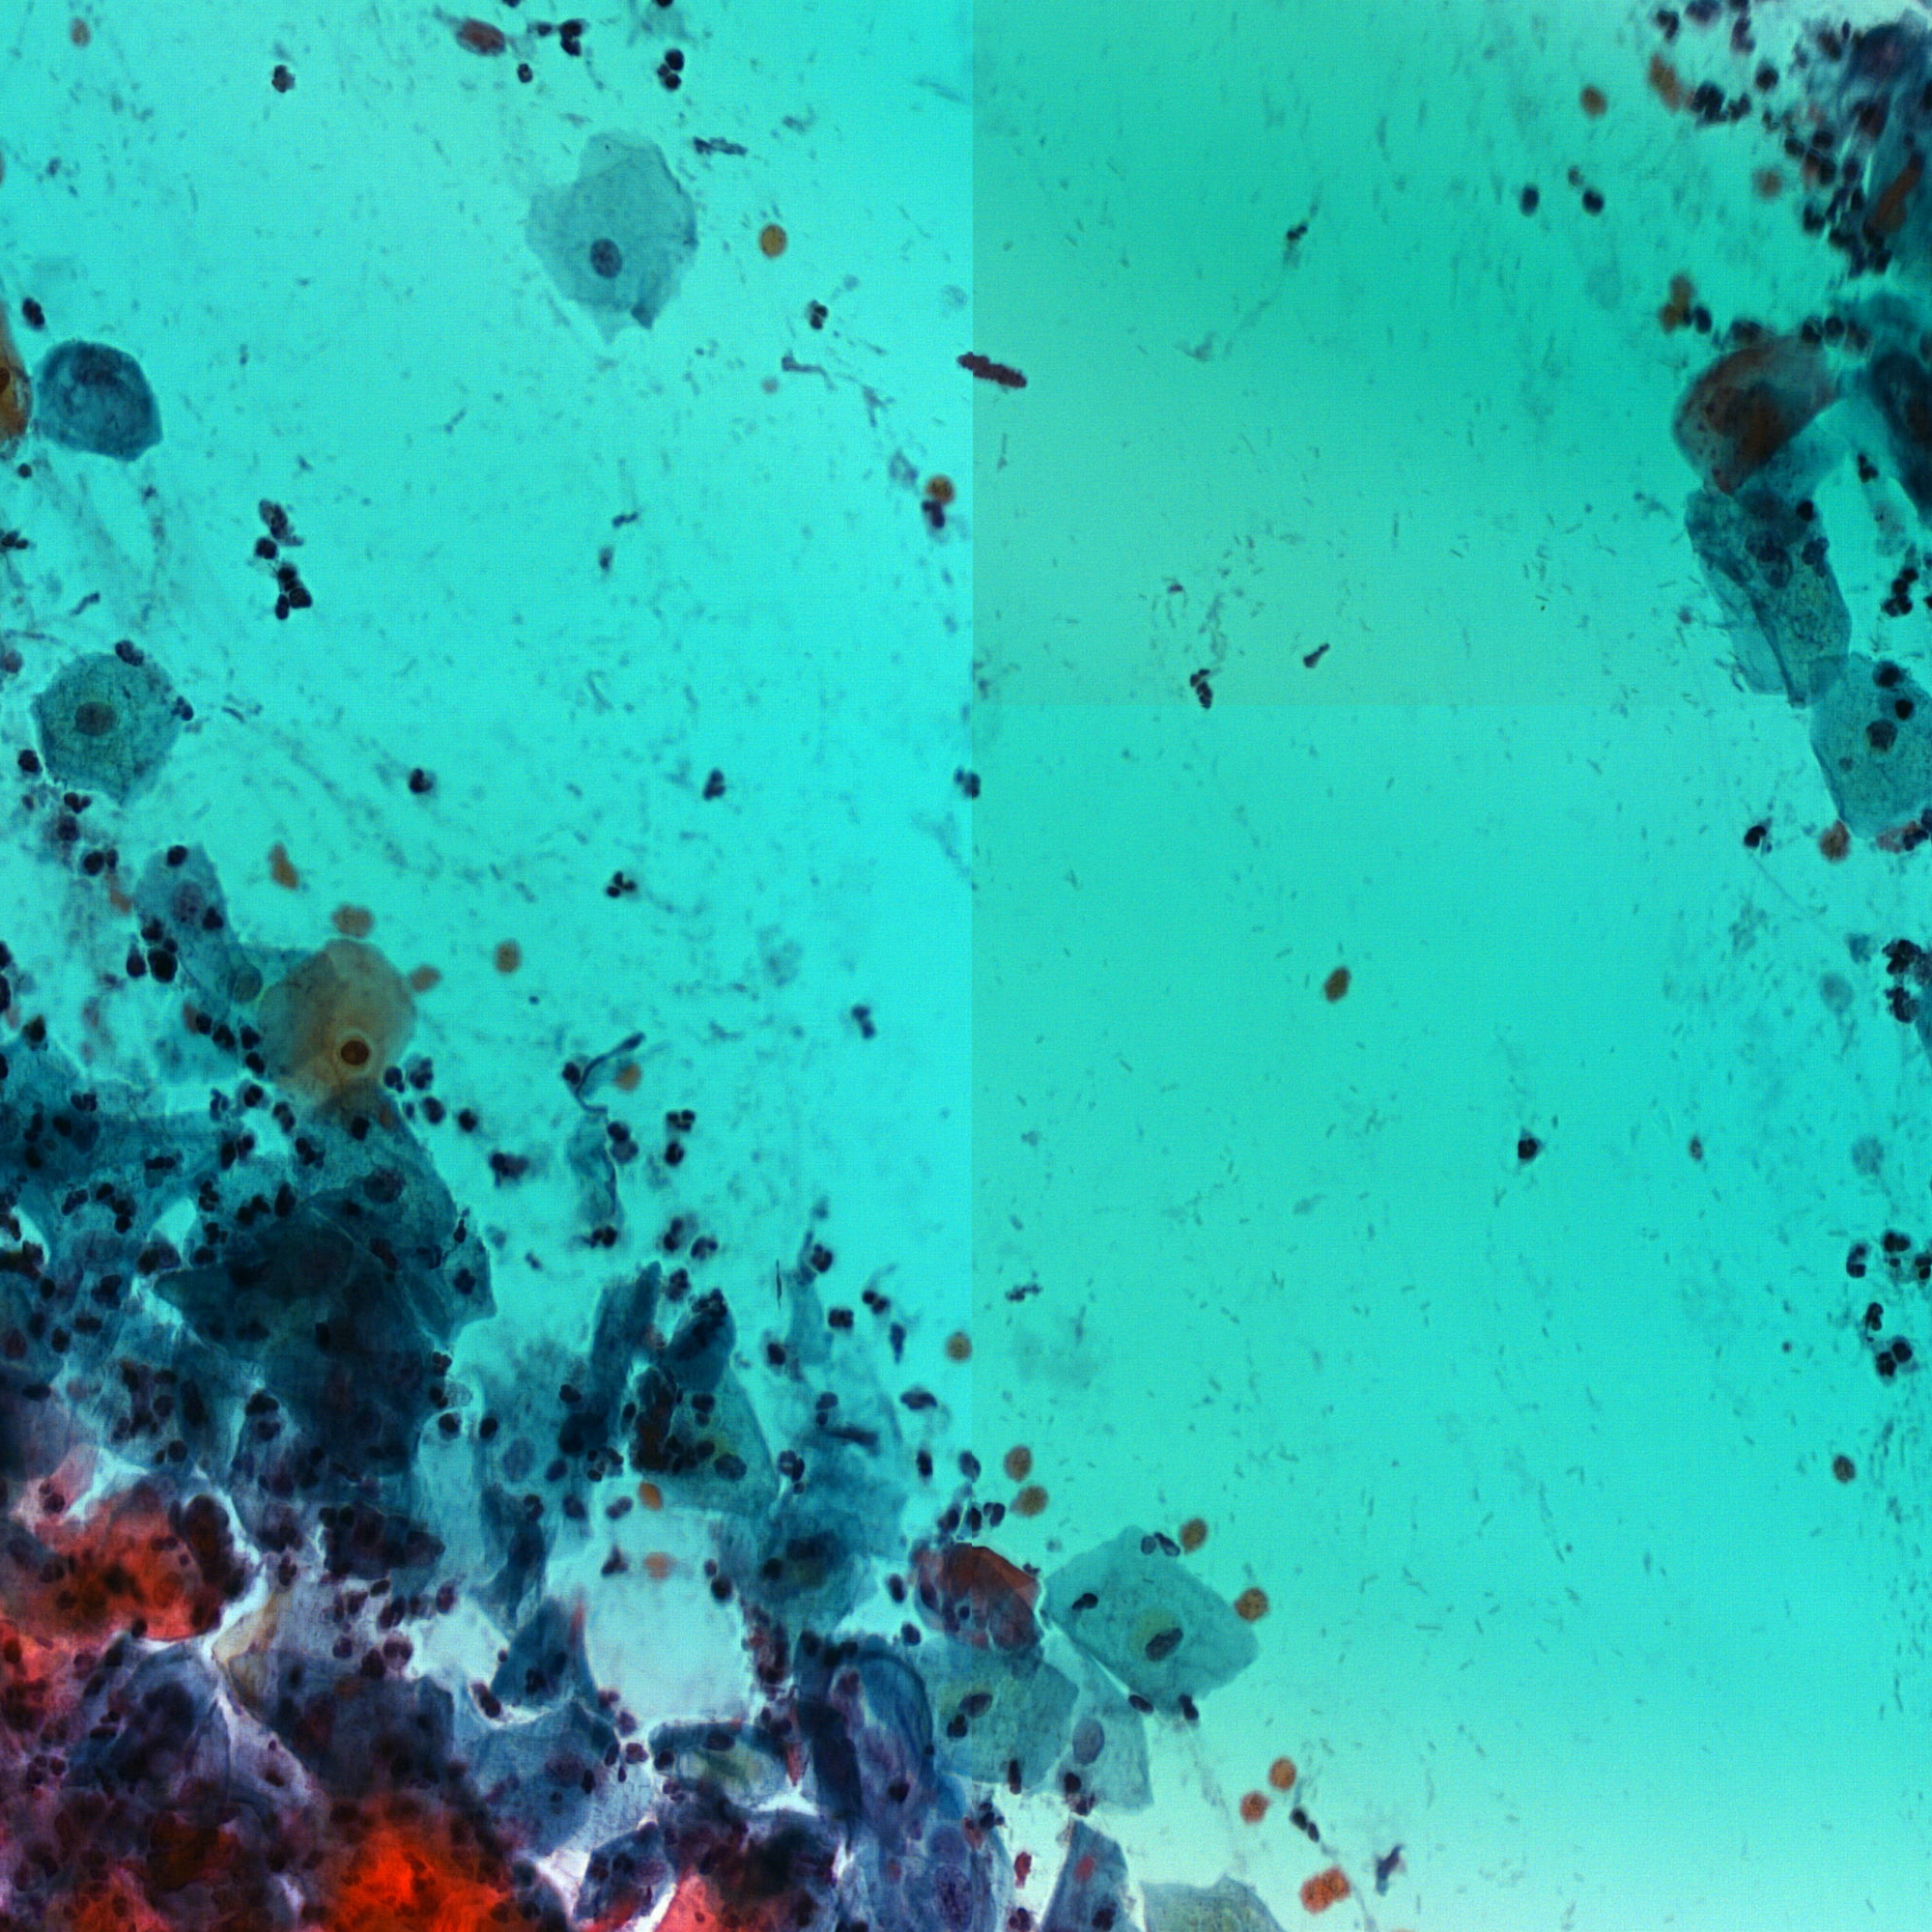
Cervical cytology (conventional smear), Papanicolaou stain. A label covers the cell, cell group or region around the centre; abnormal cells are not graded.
Classified as normal, NILM.